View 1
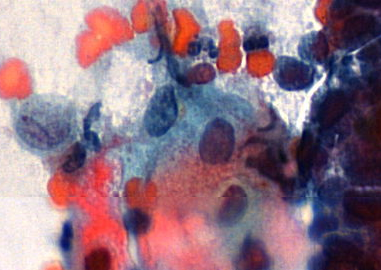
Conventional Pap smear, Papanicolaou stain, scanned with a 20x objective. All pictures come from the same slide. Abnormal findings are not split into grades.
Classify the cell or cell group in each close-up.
Read as epithelial cell abnormality.
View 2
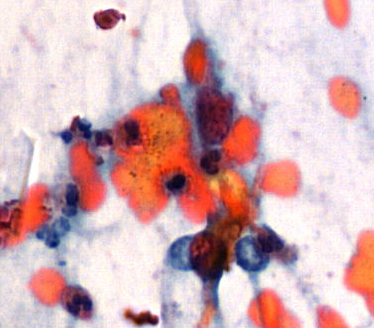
Classified as epithelial cell abnormality.